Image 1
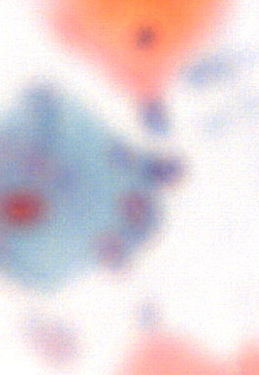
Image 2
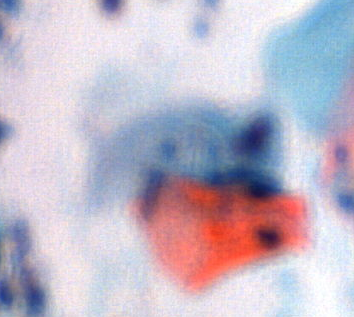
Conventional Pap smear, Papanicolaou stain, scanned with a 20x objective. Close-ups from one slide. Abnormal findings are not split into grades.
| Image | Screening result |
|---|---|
| 1 | not interpretable |
| 2 | not interpretable |